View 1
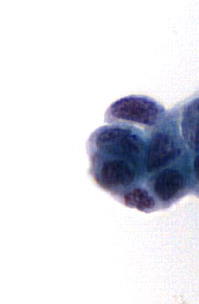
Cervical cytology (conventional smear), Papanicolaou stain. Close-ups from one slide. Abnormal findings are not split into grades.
Abnormal cells (epithelial cell abnormality).
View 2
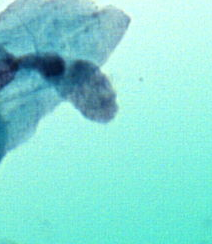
Read as negative for intraepithelial lesion or malignancy (NILM).
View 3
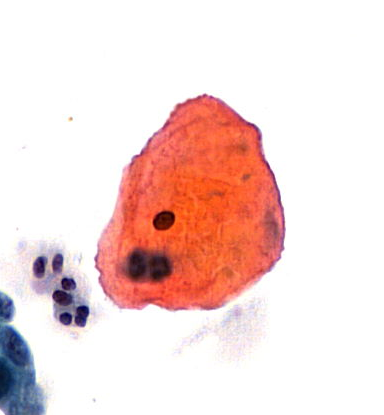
Seen here: negative for intraepithelial lesion or malignancy (NILM).
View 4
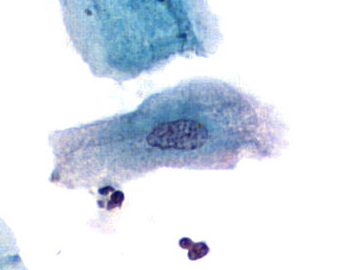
Interpretation: abnormal cells (epithelial cell abnormality).